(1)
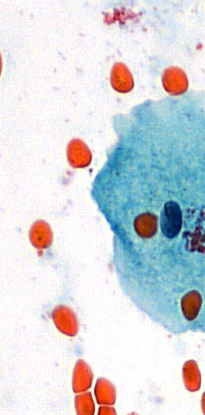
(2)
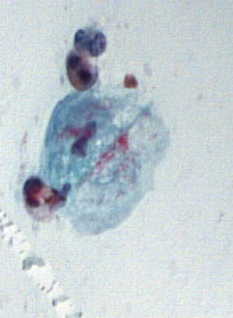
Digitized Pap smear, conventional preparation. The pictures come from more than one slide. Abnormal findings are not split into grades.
Image 1: no epithelial abnormality (NILM)
Image 2: not suitable for evaluation